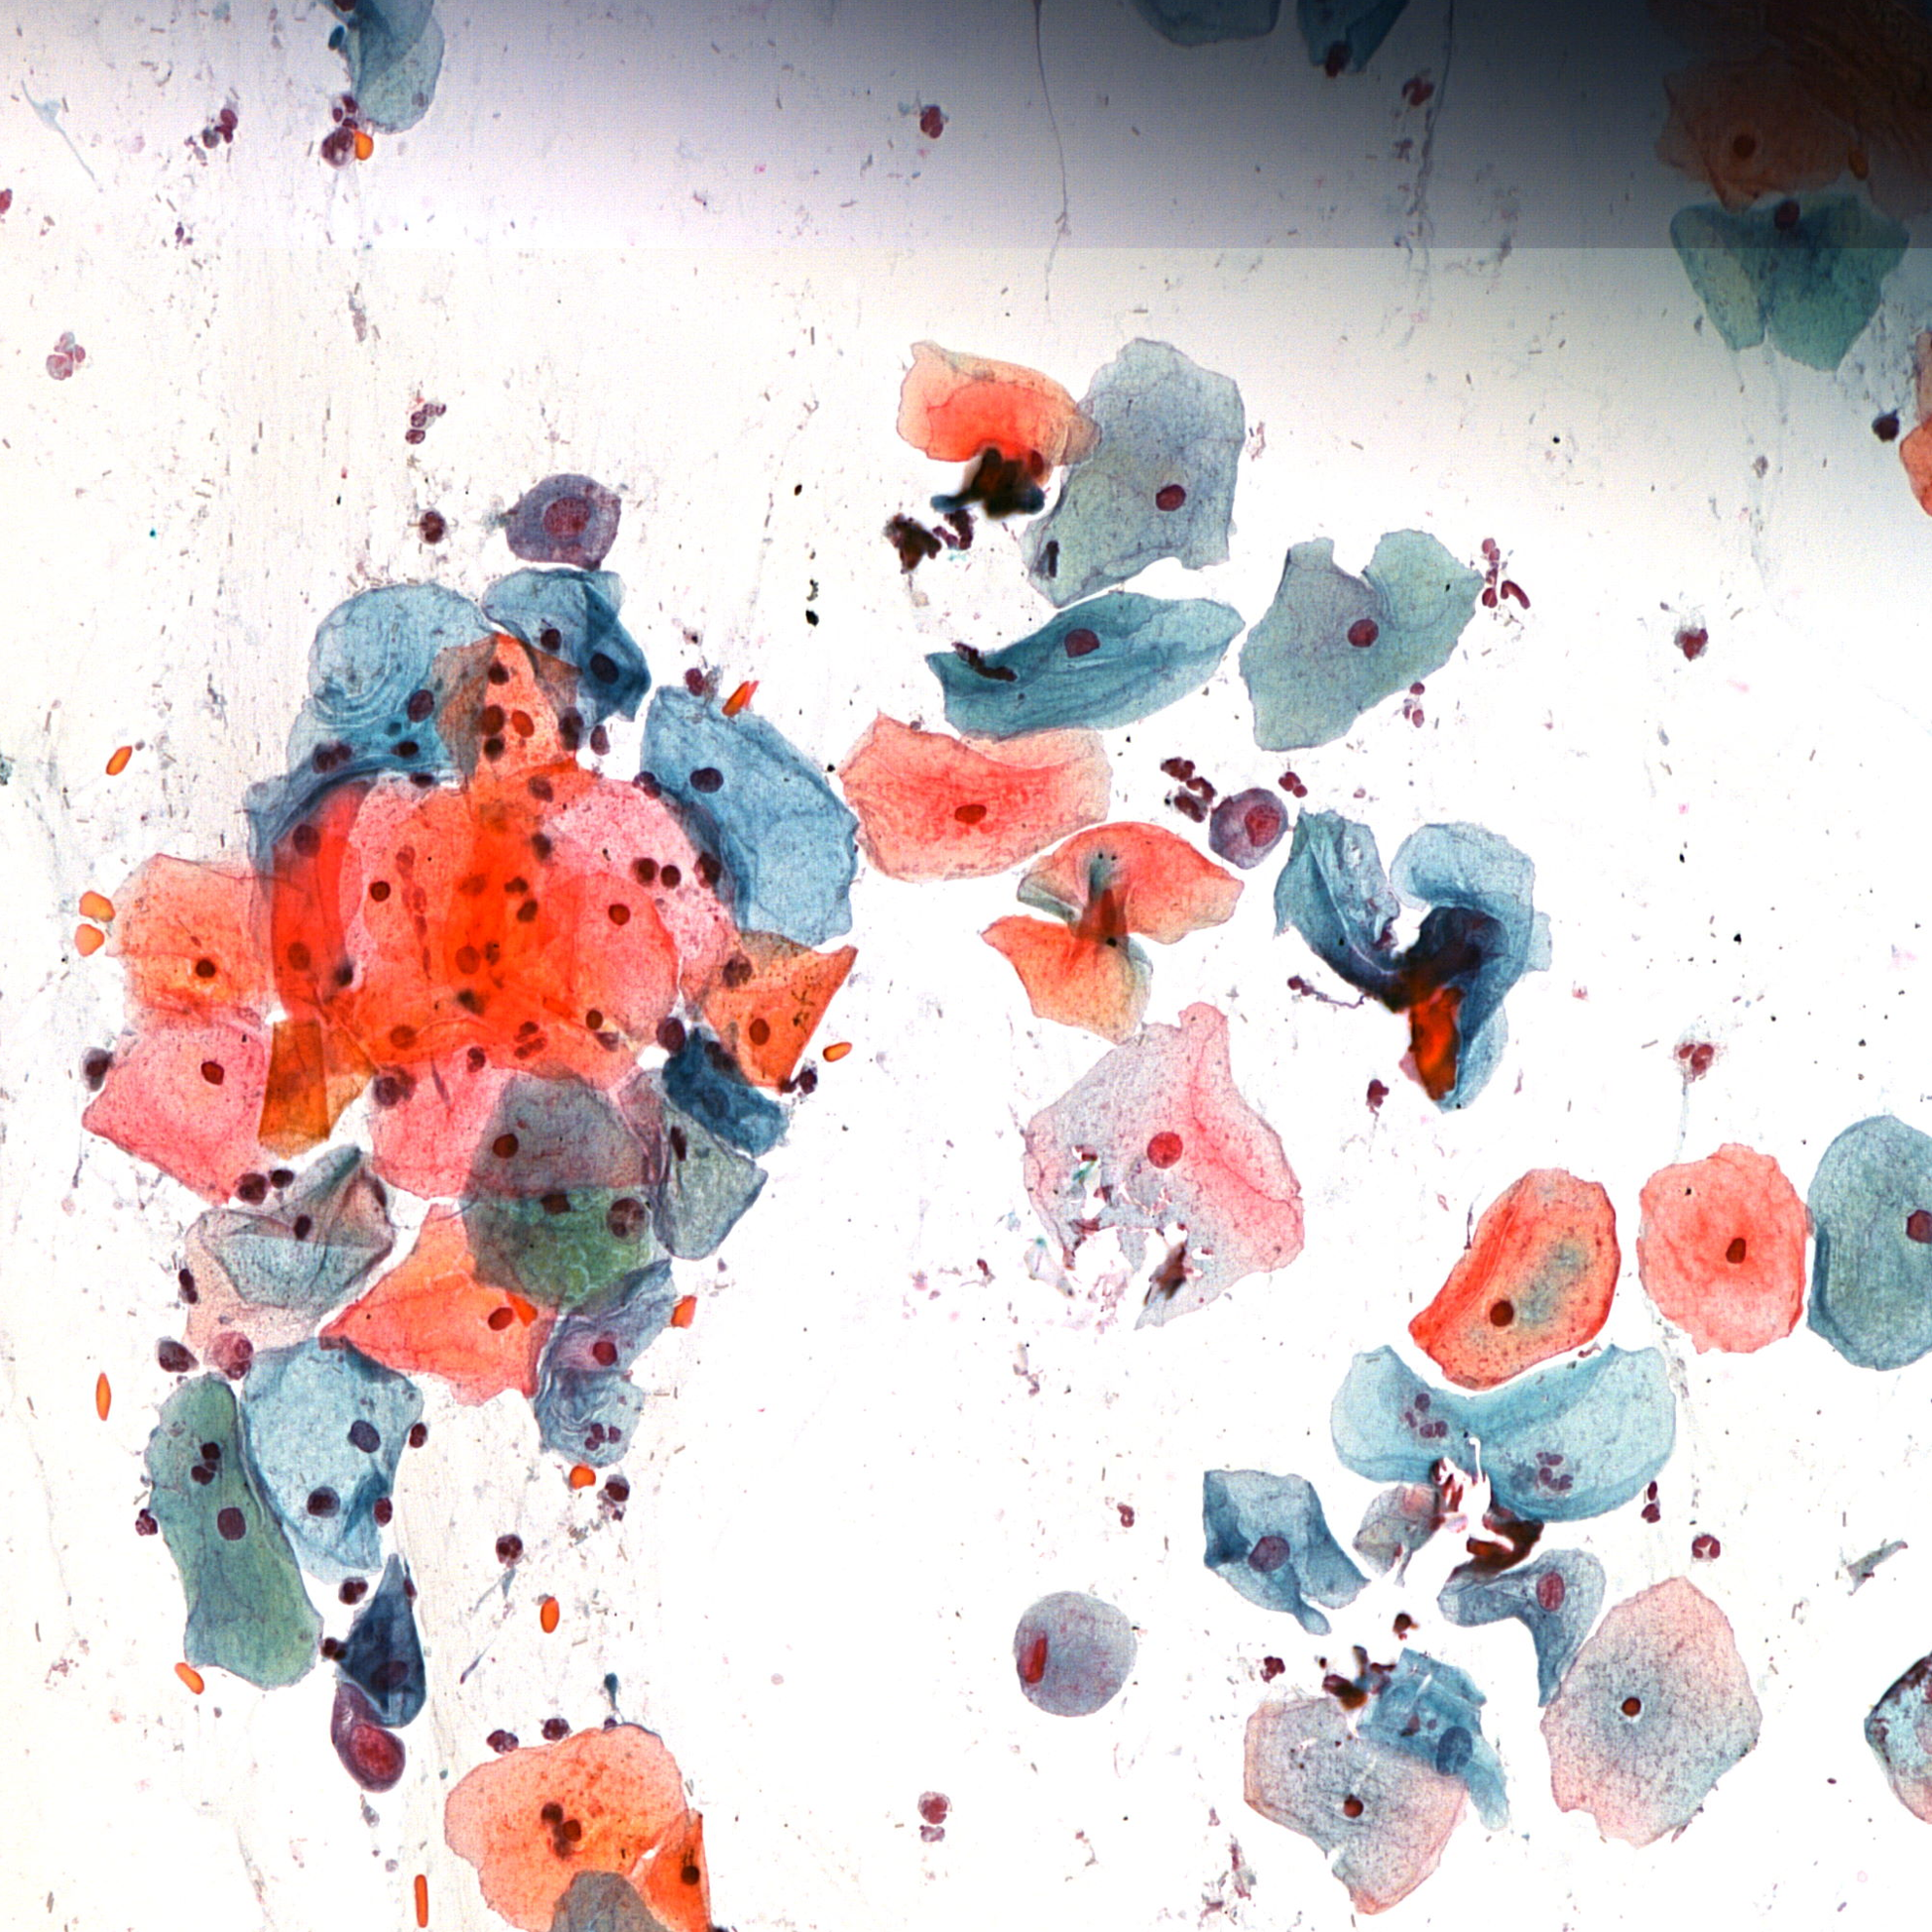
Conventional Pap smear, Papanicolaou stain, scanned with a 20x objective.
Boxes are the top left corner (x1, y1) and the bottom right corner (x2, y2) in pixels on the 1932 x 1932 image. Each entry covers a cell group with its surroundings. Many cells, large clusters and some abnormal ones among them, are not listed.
- x1=247, y1=0, x2=548, y2=215: unsuitable for assessment
- x1=1154, y1=443, x2=1569, y2=841: normal cells (NILM)
- x1=551, y1=597, x2=949, y2=1045: normal cells (NILM)
- x1=1107, y1=1378, x2=1456, y2=1711: normal cells (NILM)